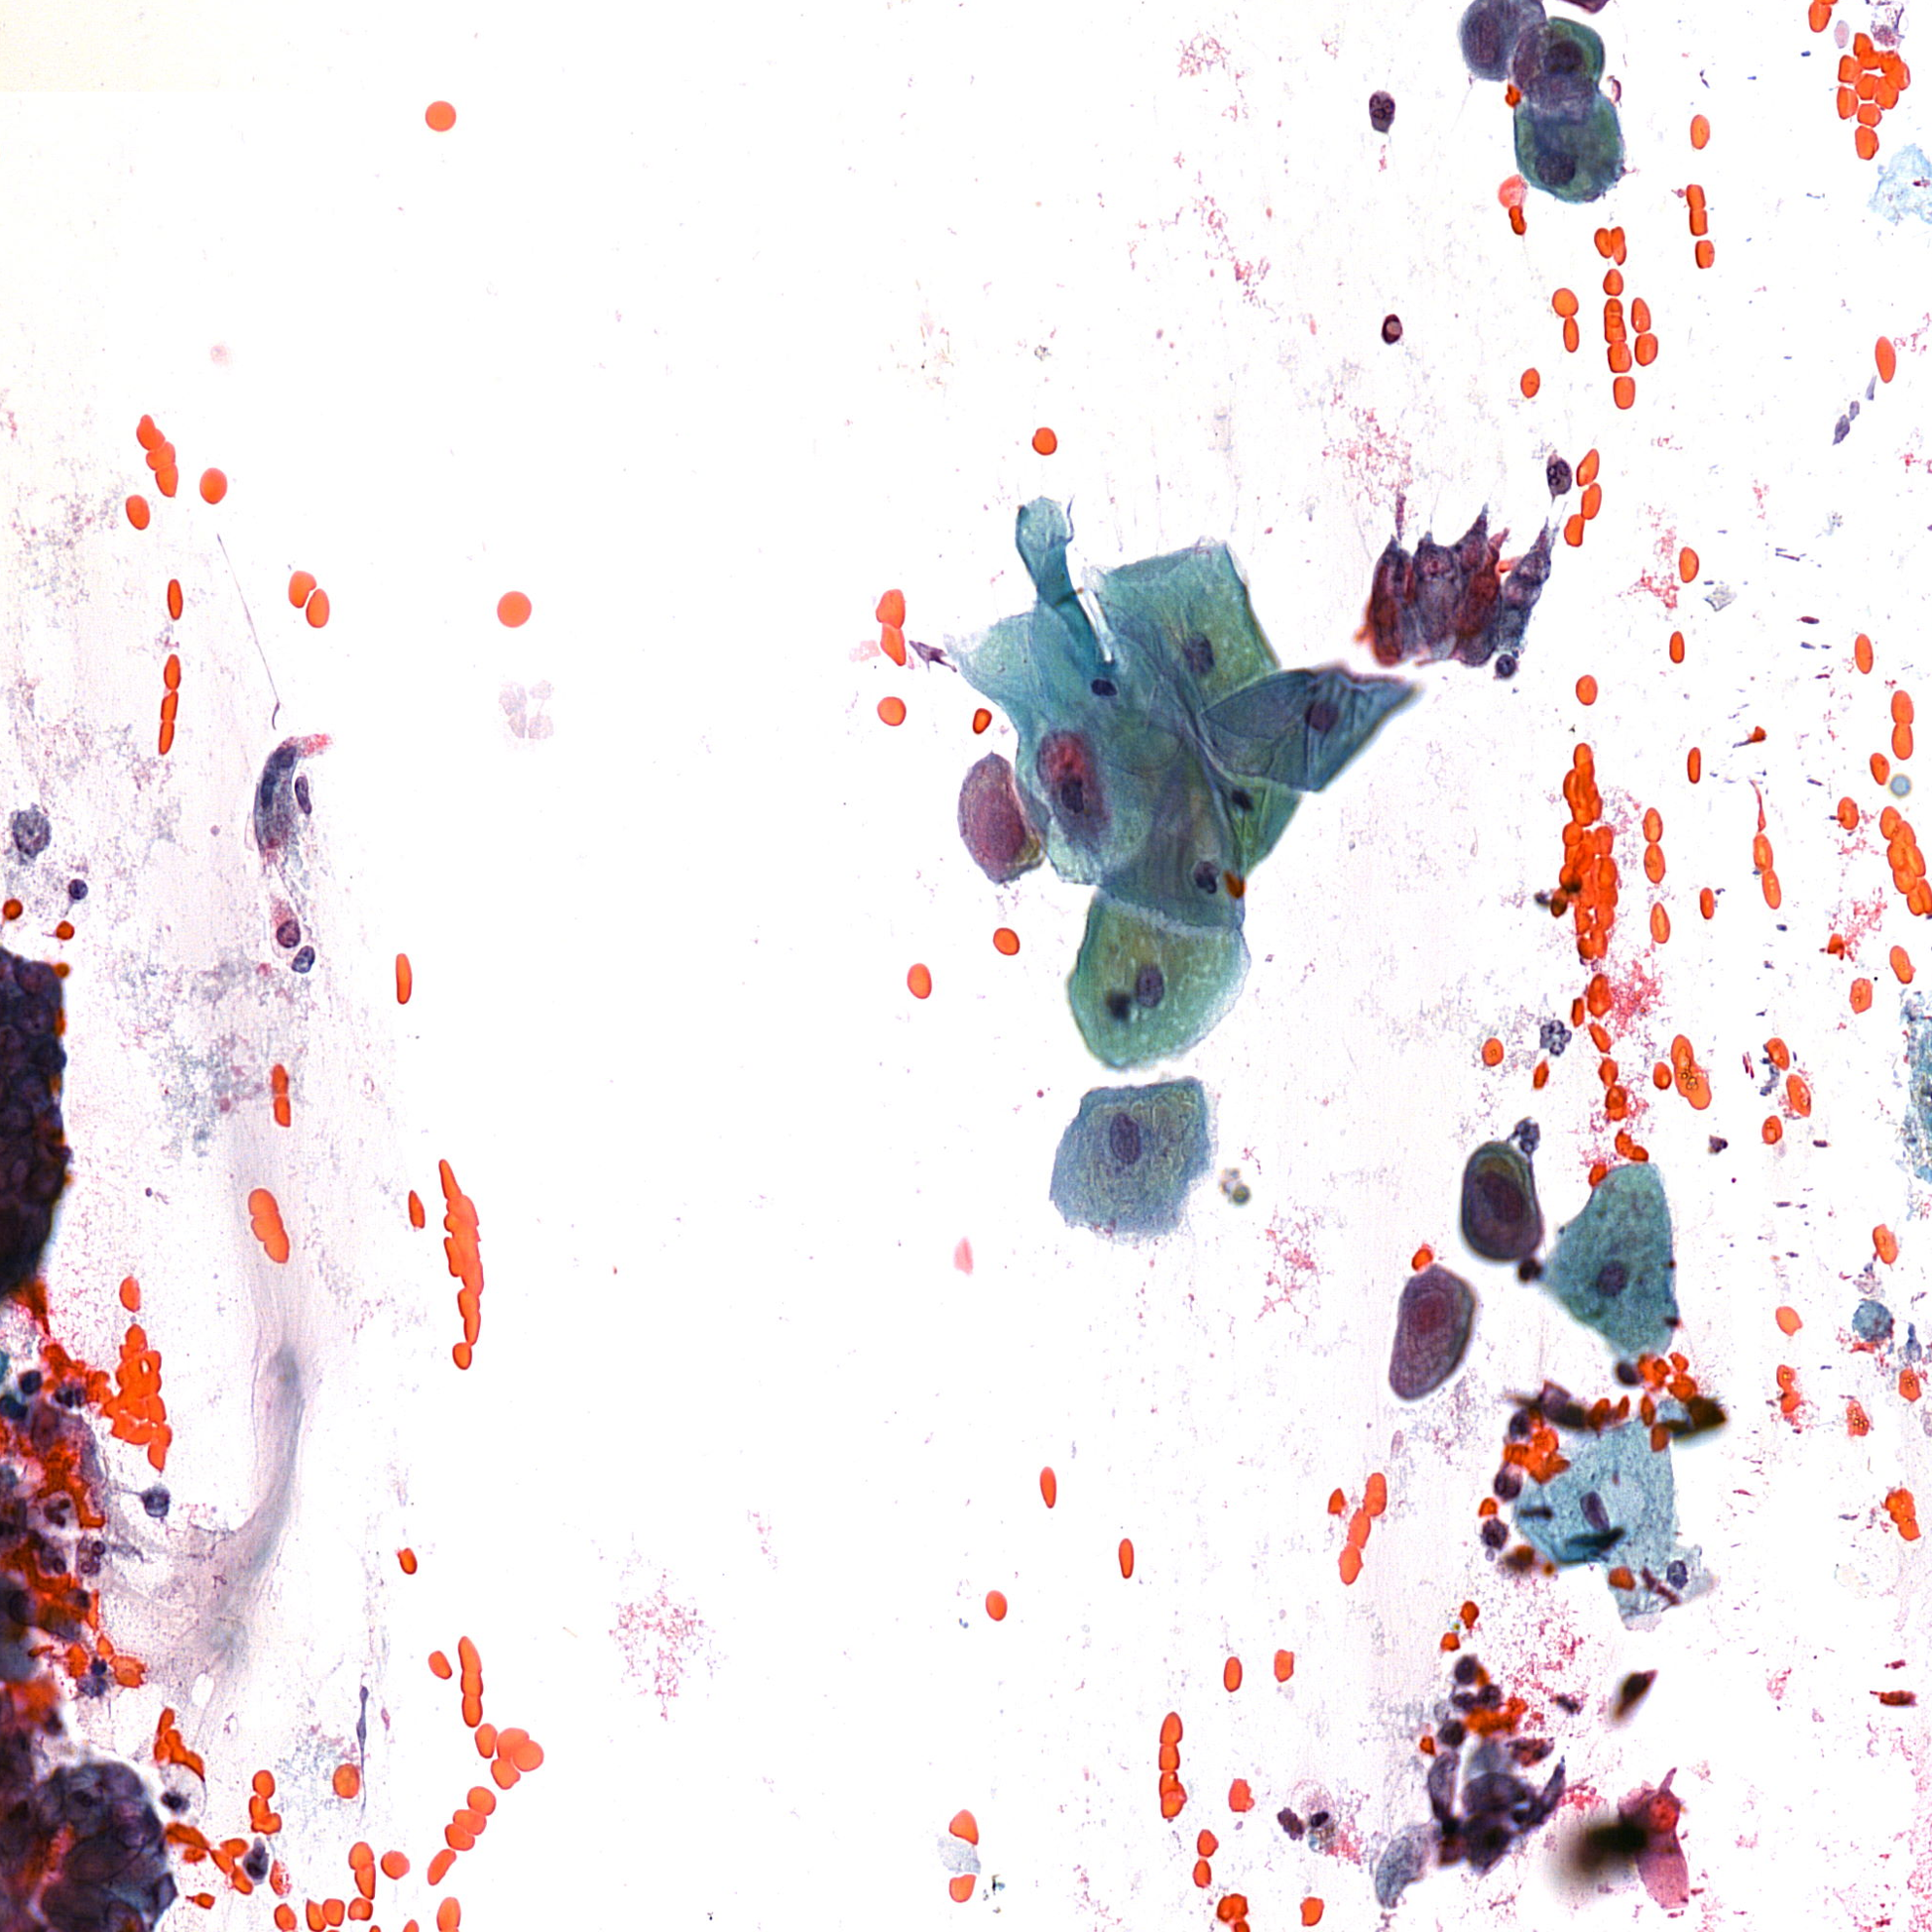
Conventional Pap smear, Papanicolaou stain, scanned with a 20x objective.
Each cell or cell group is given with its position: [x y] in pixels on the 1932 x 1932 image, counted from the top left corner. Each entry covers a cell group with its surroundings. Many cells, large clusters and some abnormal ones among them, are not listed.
1. Negative for intraepithelial lesion or malignancy (NILM): [1547 122]
2. Negative for intraepithelial lesion or malignancy (NILM): [1441 606]
3. Negative for intraepithelial lesion or malignancy (NILM): [1133 1162]
4. Negative for intraepithelial lesion or malignancy (NILM): [1596 1510]